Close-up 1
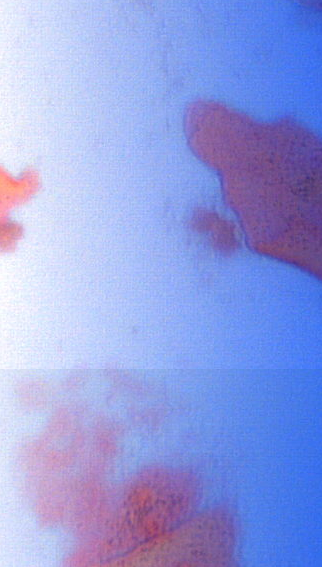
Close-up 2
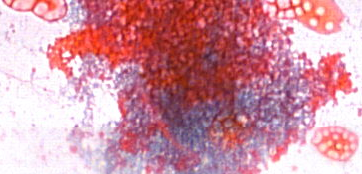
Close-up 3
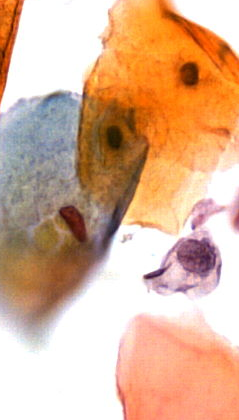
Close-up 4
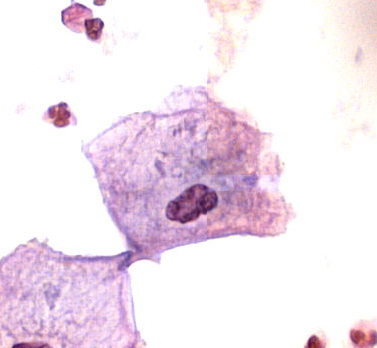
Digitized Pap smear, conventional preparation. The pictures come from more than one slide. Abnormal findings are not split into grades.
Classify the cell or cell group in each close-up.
Close-up 1: not suitable for evaluation
Close-up 2: not suitable for evaluation
Close-up 3: normal cells (NILM)
Close-up 4: epithelial cell abnormality